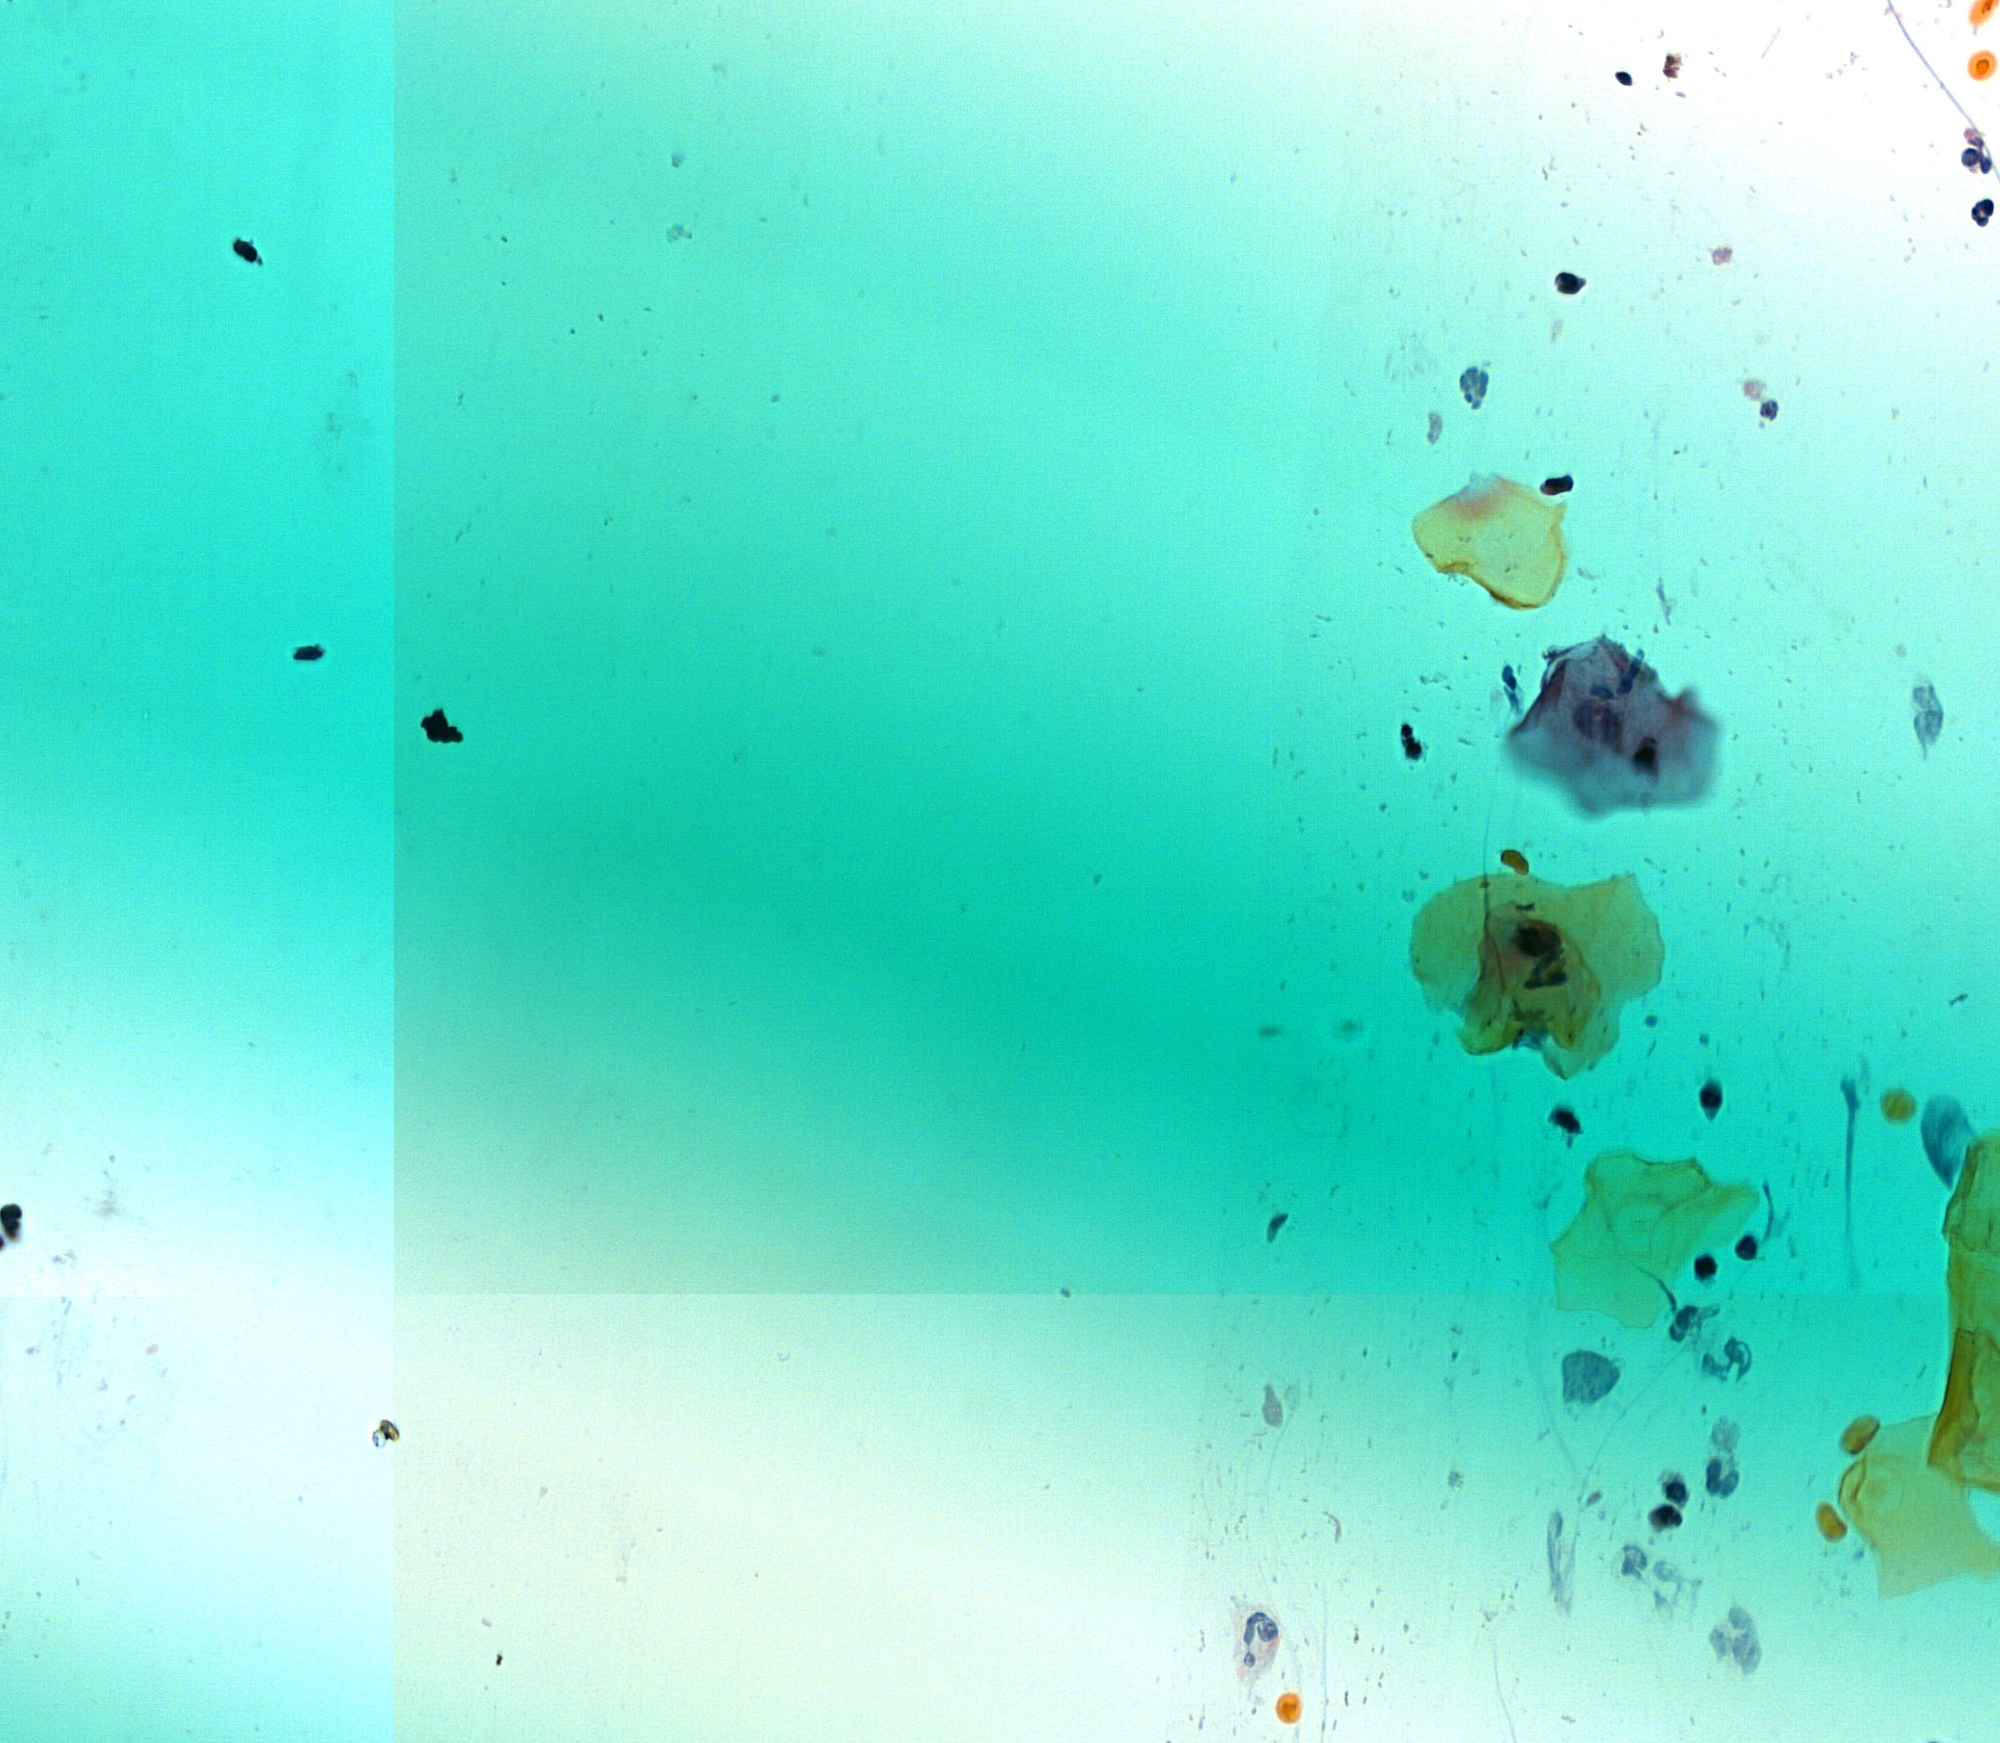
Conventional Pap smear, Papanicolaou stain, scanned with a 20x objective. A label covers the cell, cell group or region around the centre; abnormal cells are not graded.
Screening result: unsuitable for assessment